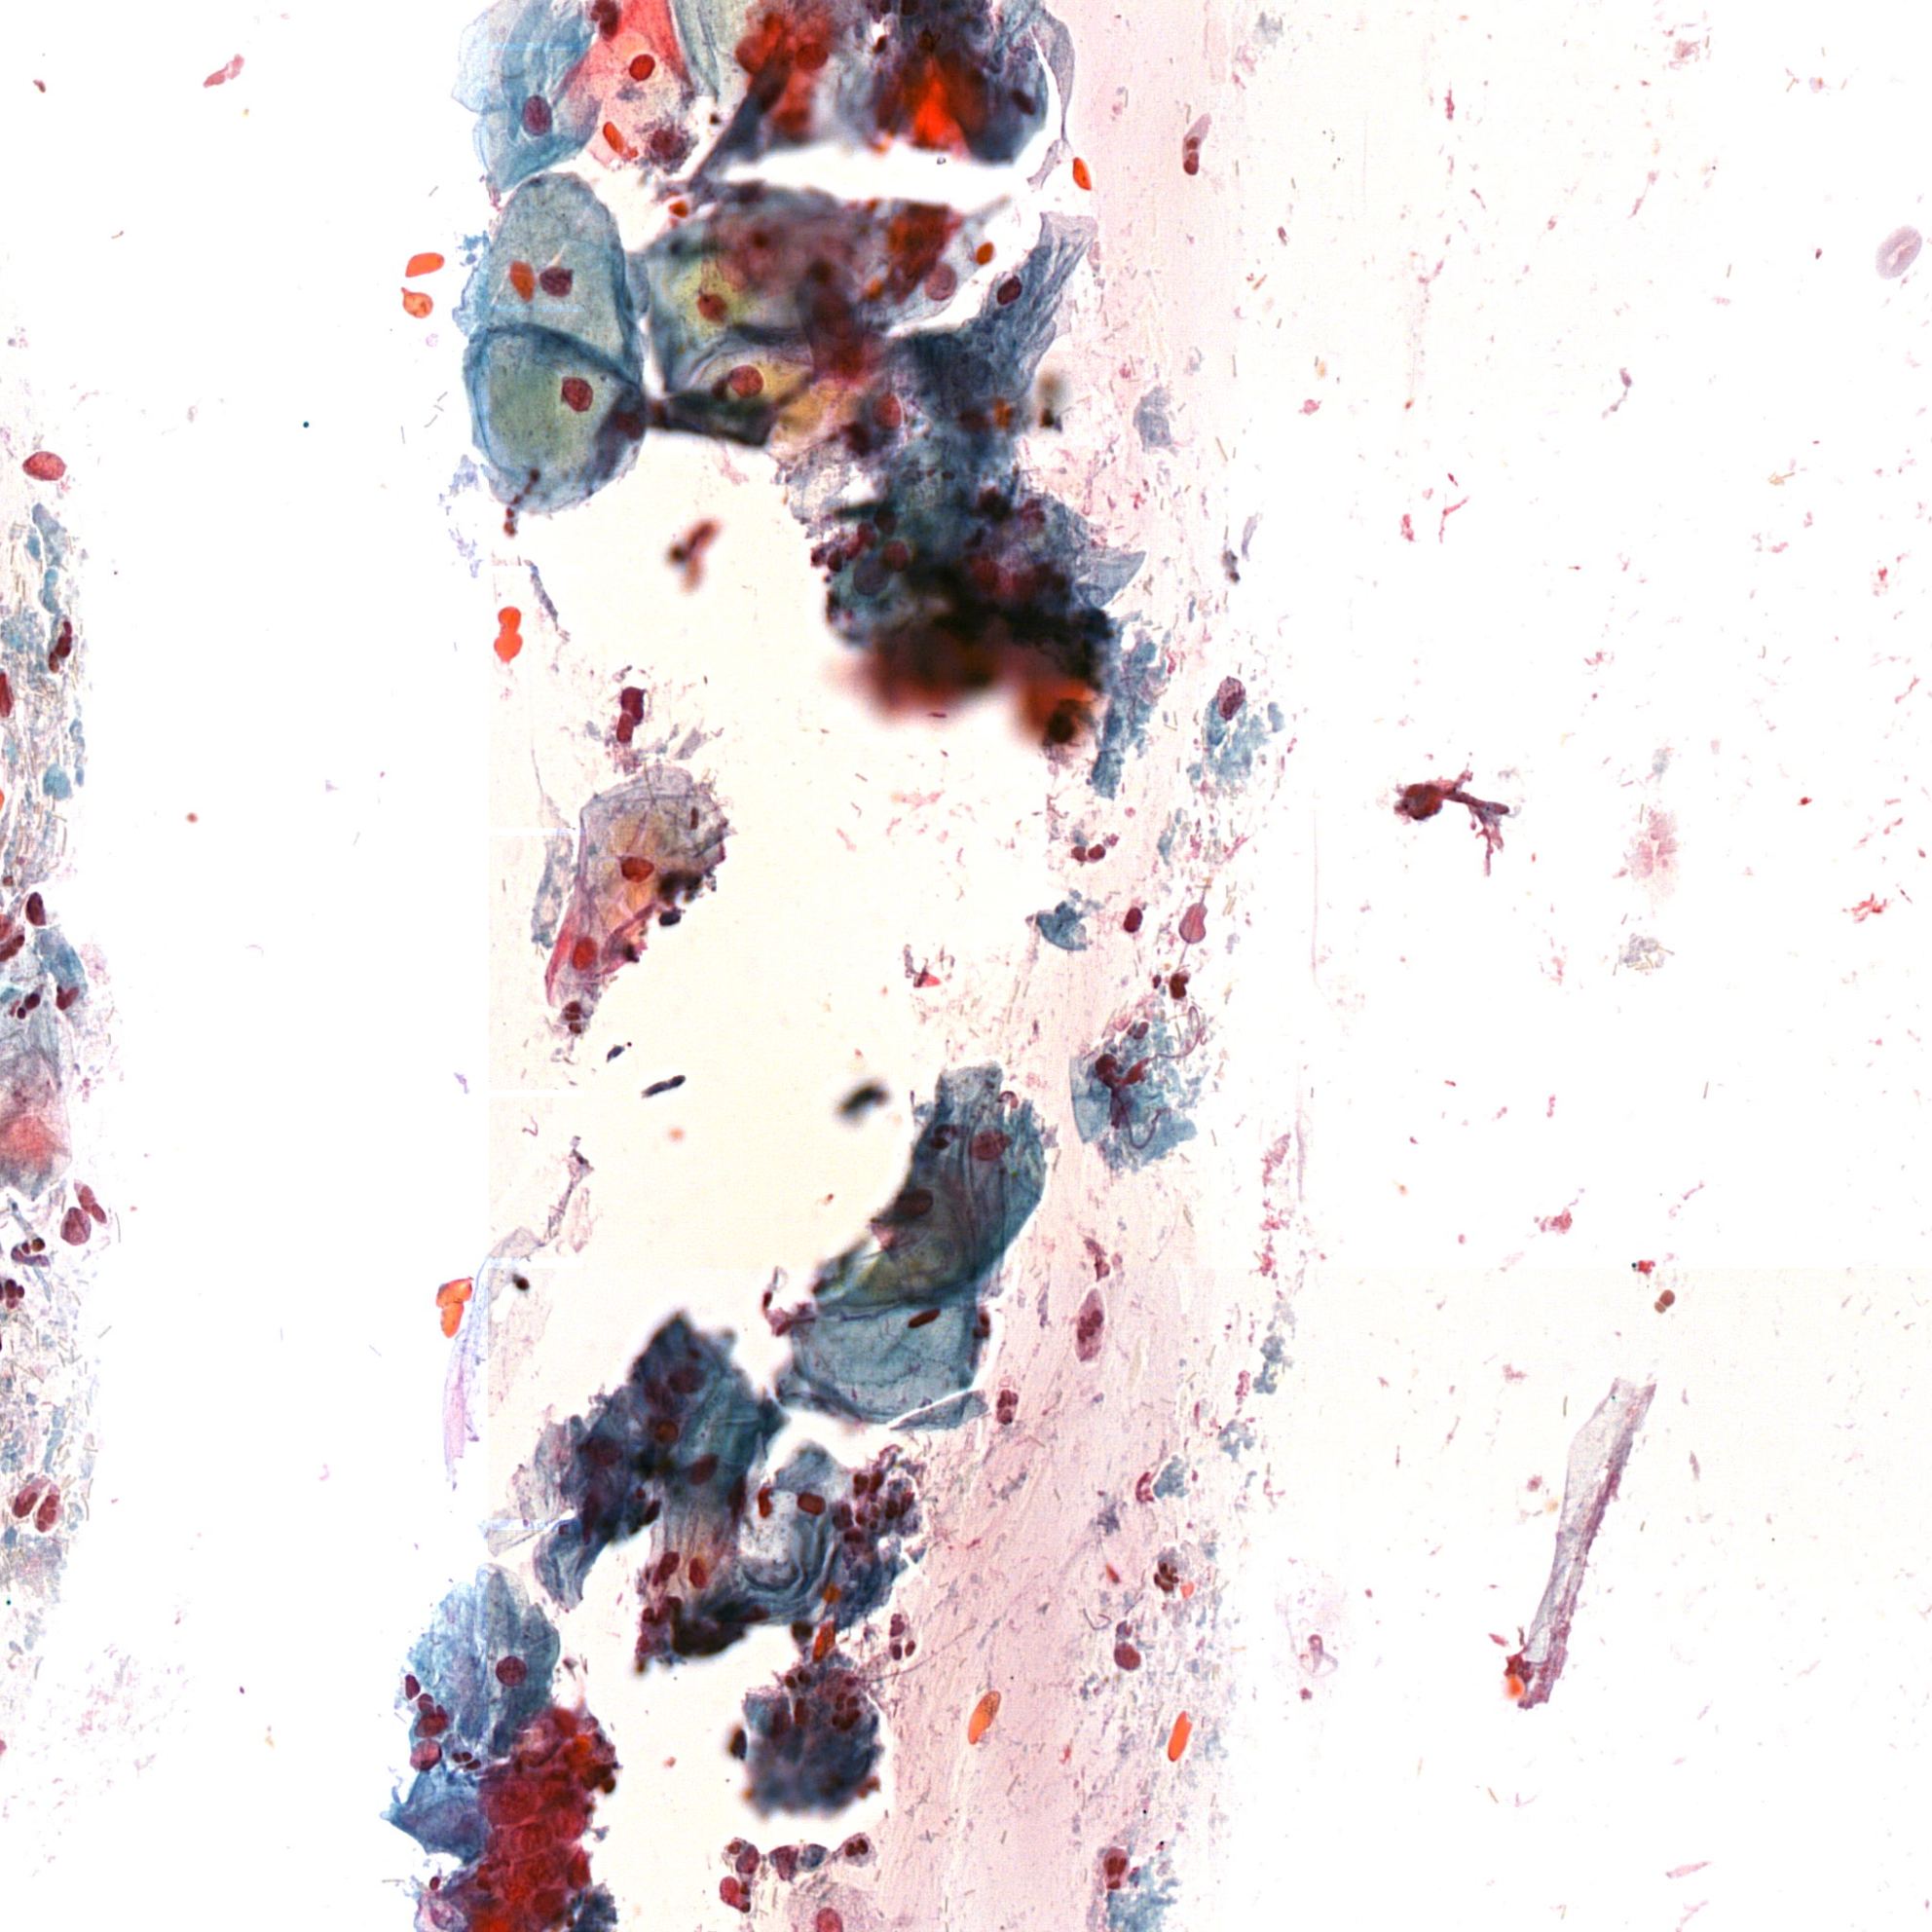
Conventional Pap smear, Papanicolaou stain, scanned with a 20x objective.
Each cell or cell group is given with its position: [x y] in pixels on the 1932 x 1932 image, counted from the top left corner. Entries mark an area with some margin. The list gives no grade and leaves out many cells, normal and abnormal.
Normal, NILM: [541 83]; [556 343]; [649 866]; [672 1433]